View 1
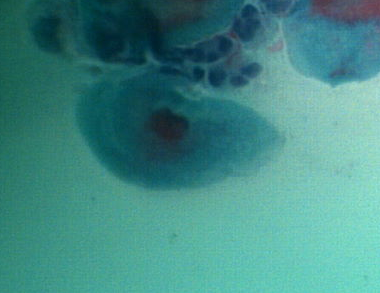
Digitized Pap smear, conventional preparation.
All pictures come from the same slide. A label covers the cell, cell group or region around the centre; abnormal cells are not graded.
{"screening_result": "normal cells (NILM)"}
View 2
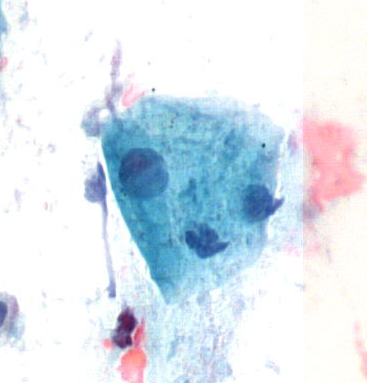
{"screening_result": "abnormal cells (epithelial cell abnormality)"}